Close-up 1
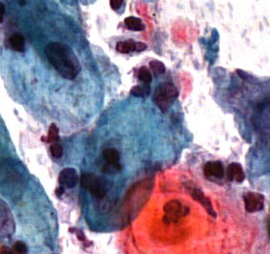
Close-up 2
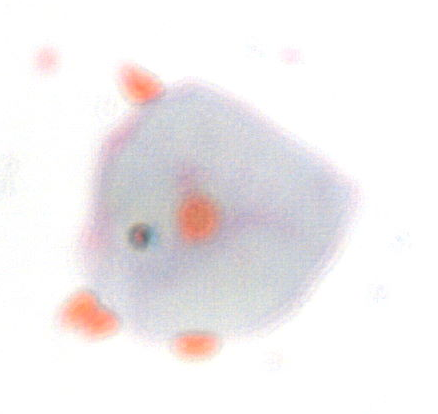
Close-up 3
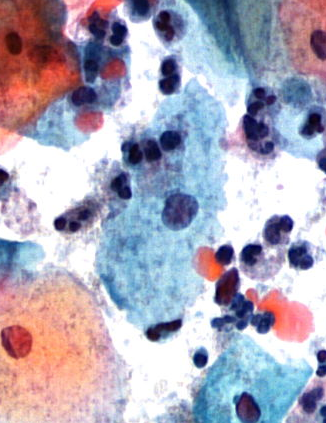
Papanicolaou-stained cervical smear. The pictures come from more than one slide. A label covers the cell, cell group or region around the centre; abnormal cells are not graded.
Close-up 1: negative for intraepithelial lesion or malignancy (NILM)
Close-up 2: unsuitable for assessment
Close-up 3: negative for intraepithelial lesion or malignancy (NILM)